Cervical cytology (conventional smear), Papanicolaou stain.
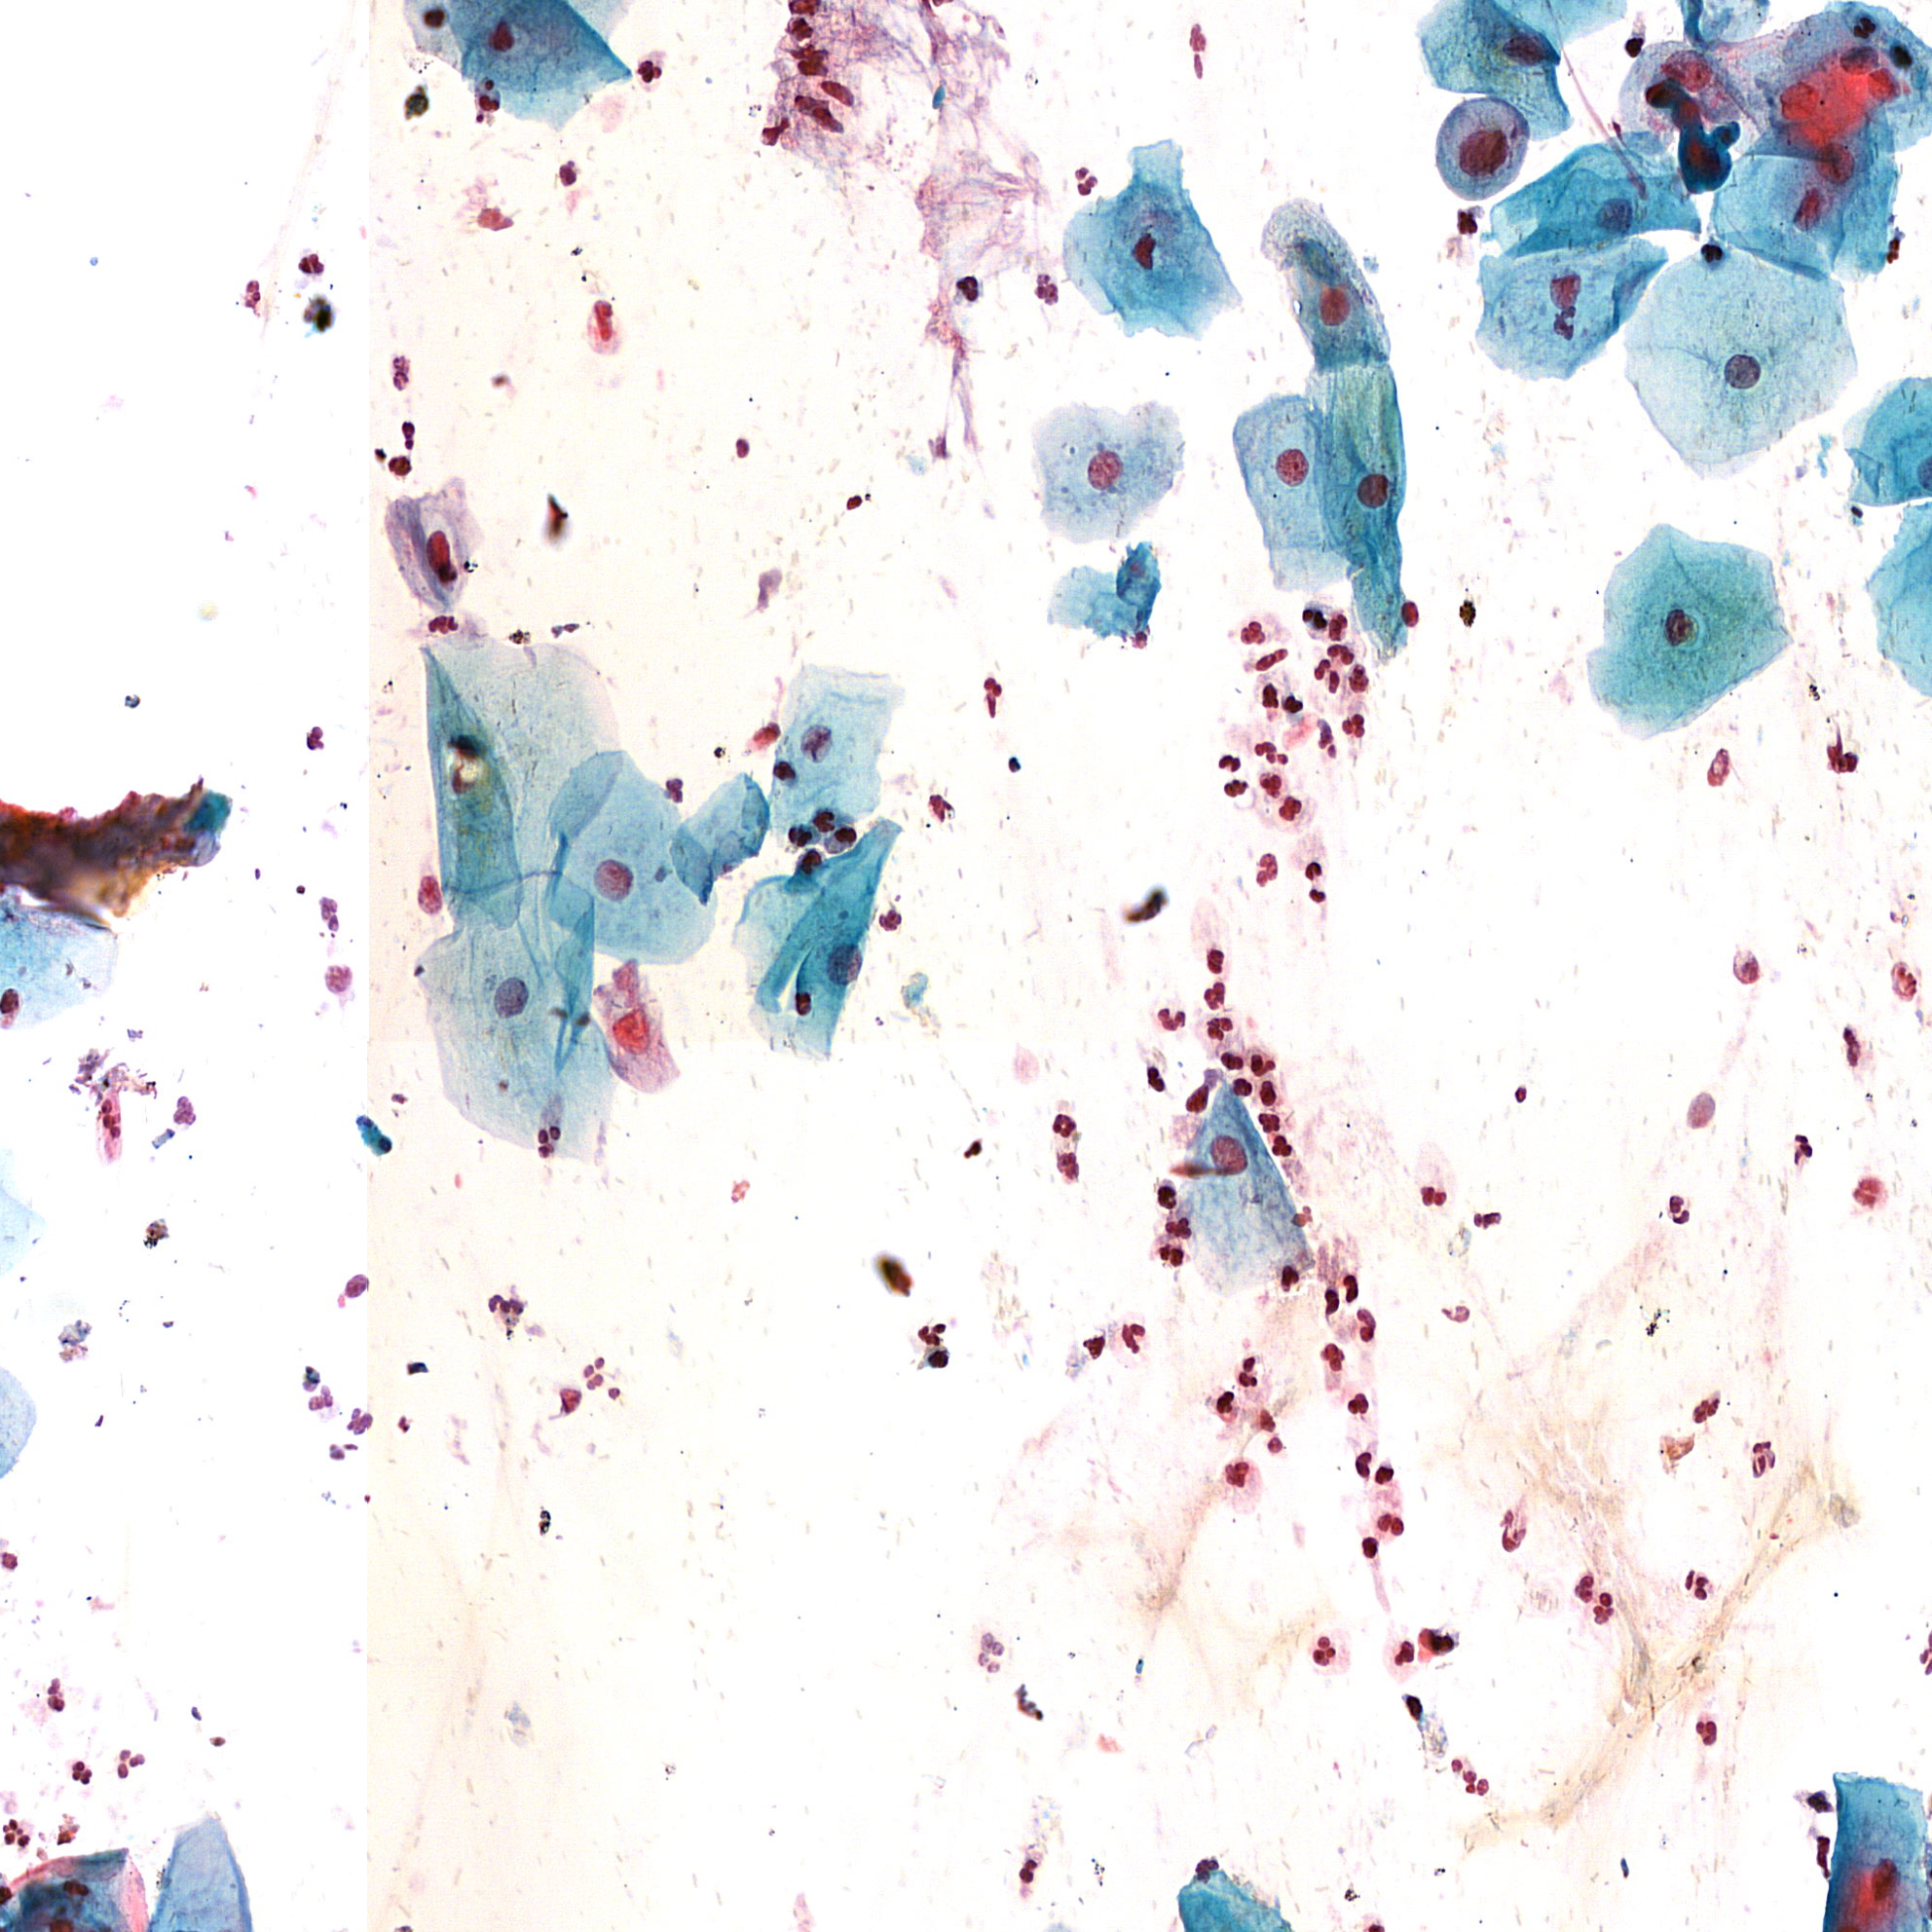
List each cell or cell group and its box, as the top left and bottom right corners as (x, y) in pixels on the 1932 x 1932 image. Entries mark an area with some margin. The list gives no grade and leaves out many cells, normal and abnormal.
- (1503, 431), (1876, 827): normal, NILM
- (1745, 1681), (1932, 1932): normal, NILM